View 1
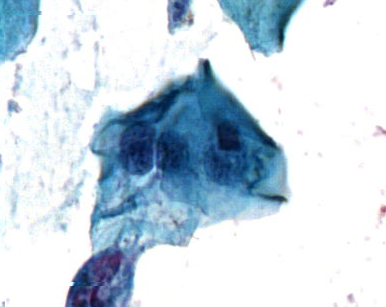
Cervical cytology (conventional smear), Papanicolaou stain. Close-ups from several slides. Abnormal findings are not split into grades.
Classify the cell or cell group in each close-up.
Classified as abnormal cells (epithelial cell abnormality).
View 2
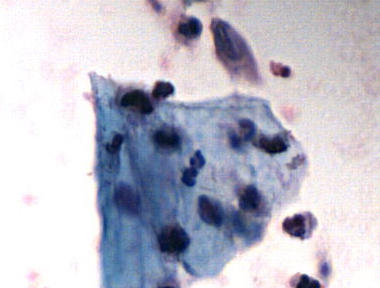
Negative for intraepithelial lesion or malignancy (NILM).
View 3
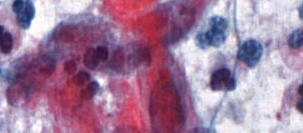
Read as abnormal cells (epithelial cell abnormality).
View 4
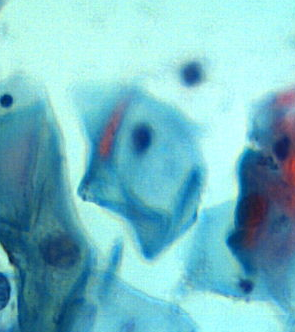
Classified as unsuitable for assessment.
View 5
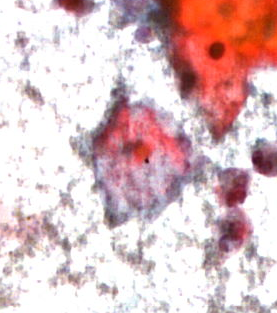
Seen here: negative for intraepithelial lesion or malignancy (NILM).